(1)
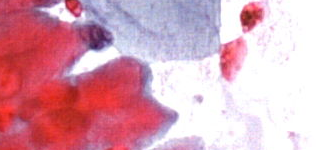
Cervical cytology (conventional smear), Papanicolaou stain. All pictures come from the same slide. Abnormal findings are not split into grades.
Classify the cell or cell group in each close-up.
Not interpretable.
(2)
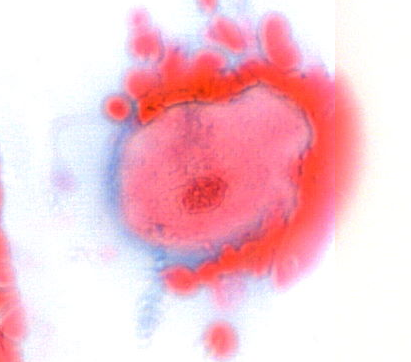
Read as not interpretable.
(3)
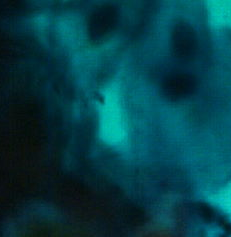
Interpretation: not interpretable.
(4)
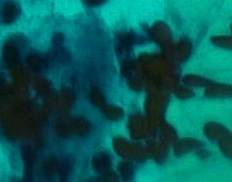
Interpretation: not interpretable.
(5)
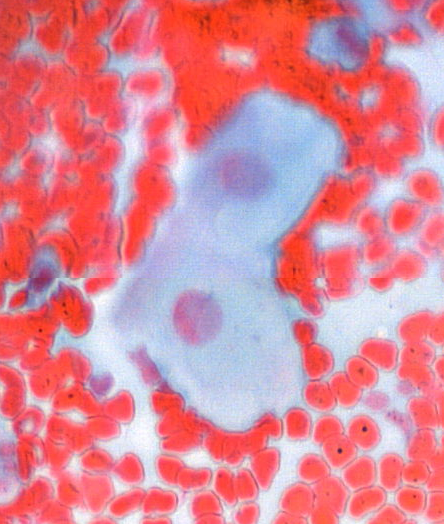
Classified as not interpretable.
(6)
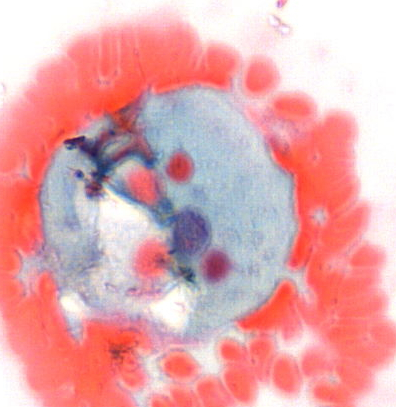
Seen here: not interpretable.